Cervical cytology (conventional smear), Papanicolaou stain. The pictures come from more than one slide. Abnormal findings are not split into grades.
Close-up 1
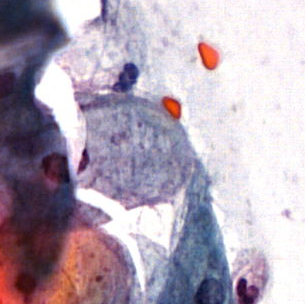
Read as no epithelial abnormality (NILM).
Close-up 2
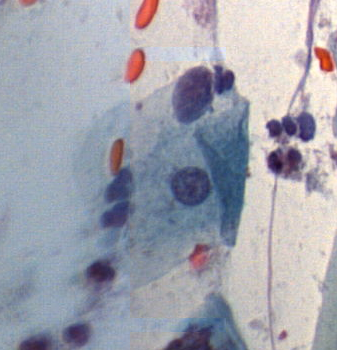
No epithelial abnormality (NILM).
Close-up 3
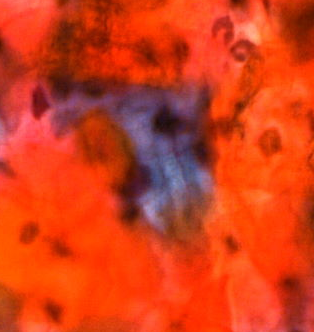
Unsuitable for assessment.
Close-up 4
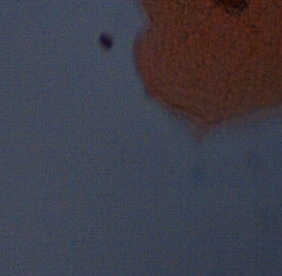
Unsuitable for assessment.